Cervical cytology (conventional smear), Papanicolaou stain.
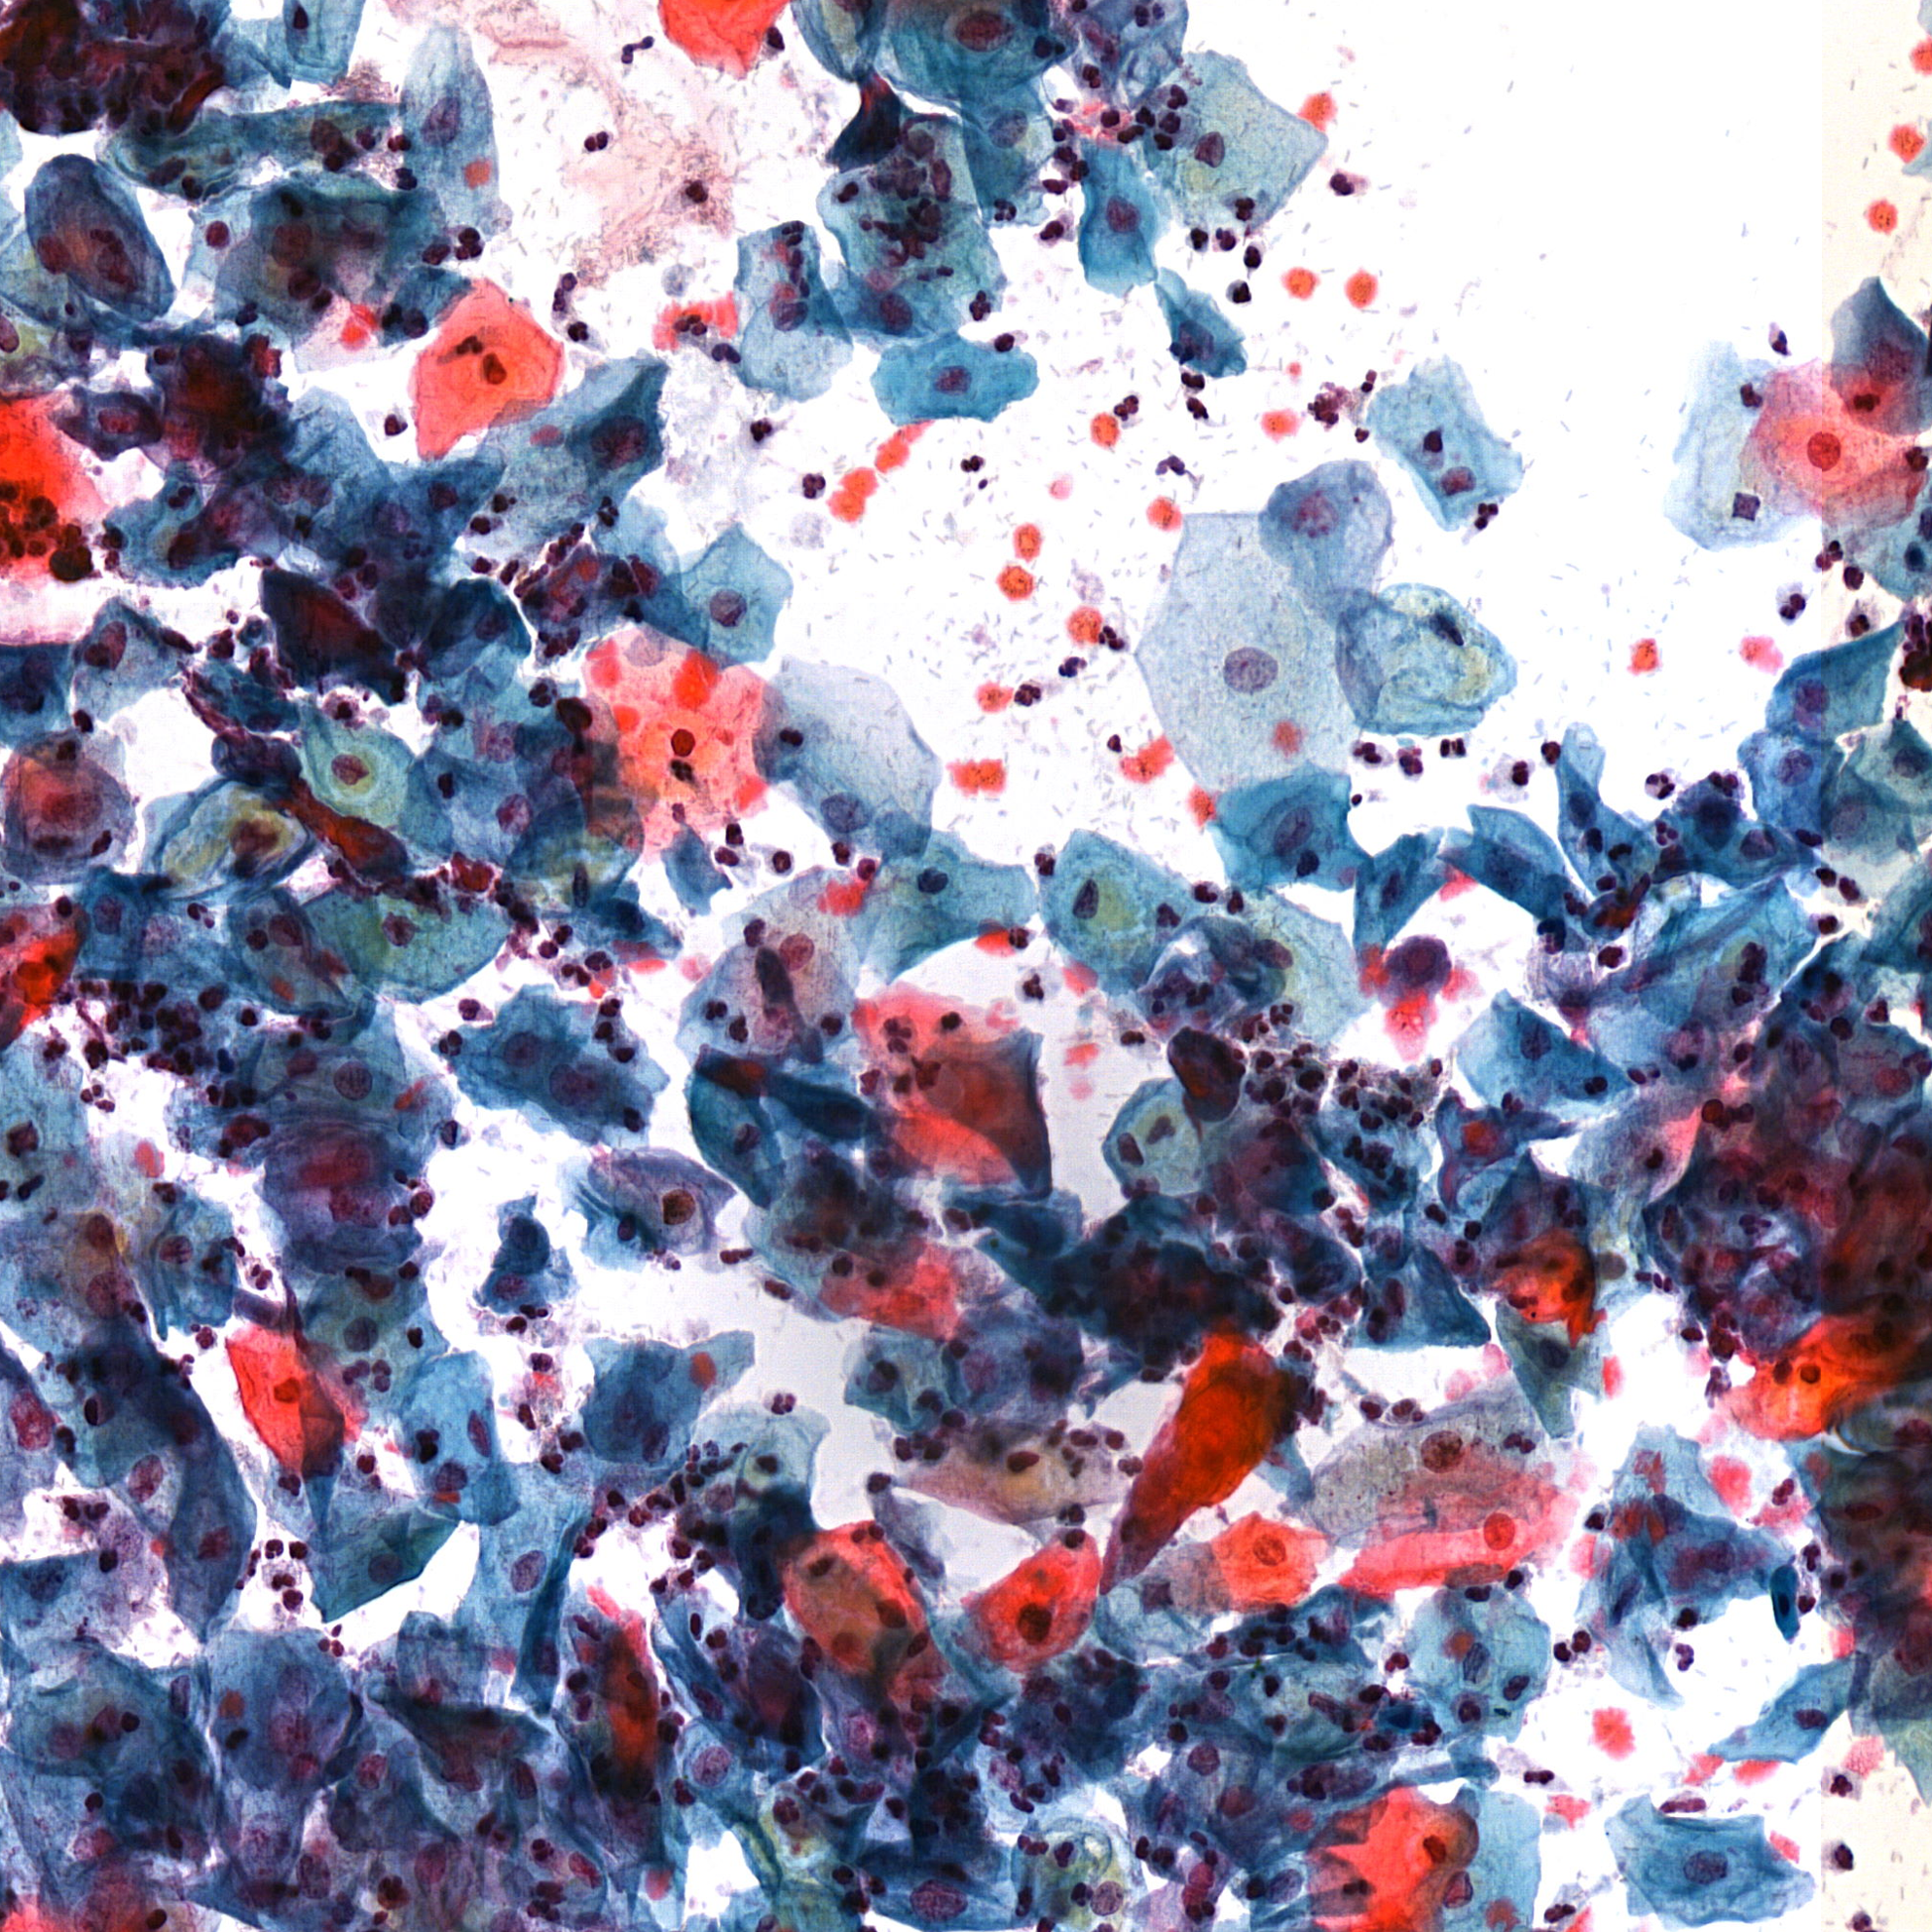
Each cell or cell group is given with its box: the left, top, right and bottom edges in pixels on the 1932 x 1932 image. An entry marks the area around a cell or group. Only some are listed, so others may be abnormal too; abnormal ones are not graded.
Abnormal cells (epithelial cell abnormality): left=0, top=79, right=253, bottom=462
No epithelial abnormality (NILM): left=218, top=776, right=590, bottom=1078; left=518, top=1137, right=745, bottom=1352; left=1516, top=1710, right=1898, bottom=1932